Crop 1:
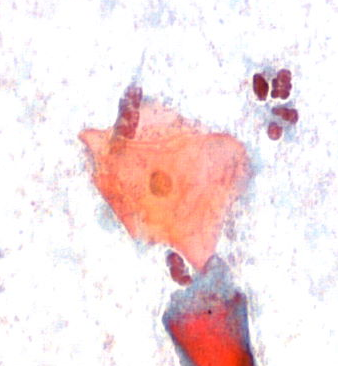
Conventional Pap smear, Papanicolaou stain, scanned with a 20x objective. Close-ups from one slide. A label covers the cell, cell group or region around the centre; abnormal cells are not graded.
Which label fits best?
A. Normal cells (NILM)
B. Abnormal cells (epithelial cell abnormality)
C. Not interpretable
A. Normal cells (NILM)
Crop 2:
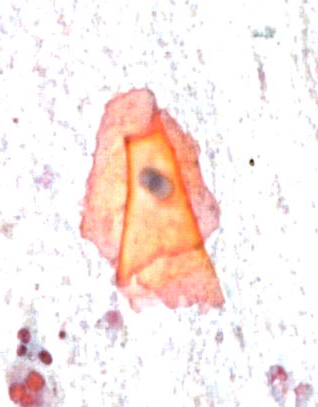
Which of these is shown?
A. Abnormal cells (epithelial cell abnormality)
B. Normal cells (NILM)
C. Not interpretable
B. Normal cells (NILM)